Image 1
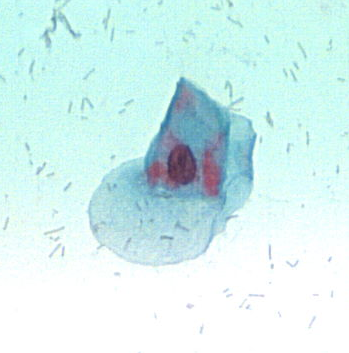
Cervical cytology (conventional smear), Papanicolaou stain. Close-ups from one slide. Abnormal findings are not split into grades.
{"screening_result": "normal cells (NILM)"}
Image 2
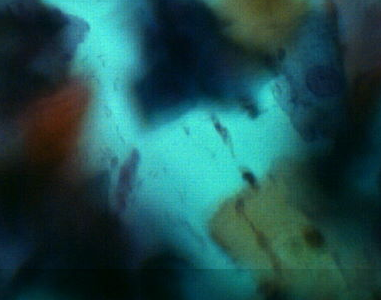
{"screening_result": "not interpretable"}
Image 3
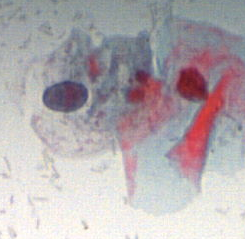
{"screening_result": "normal cells (NILM)"}